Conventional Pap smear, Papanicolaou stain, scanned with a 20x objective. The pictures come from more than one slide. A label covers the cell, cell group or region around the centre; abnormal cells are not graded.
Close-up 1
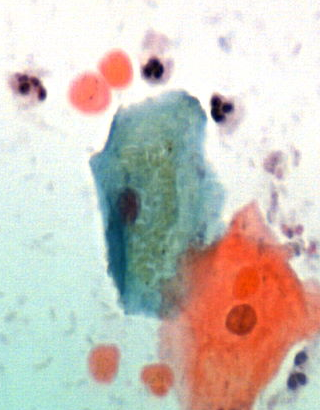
No epithelial abnormality (NILM).
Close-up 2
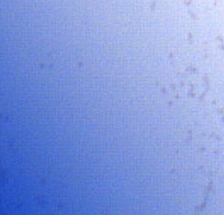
Read as unsuitable for assessment.
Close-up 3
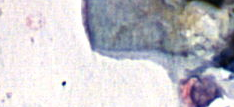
Unsuitable for assessment.